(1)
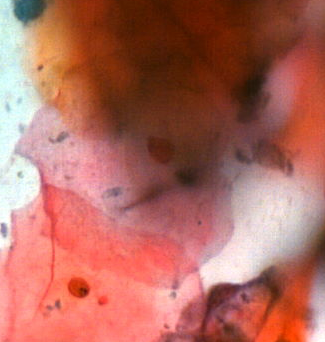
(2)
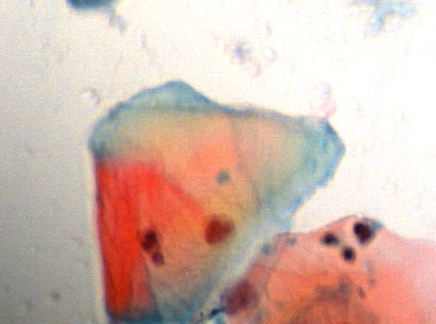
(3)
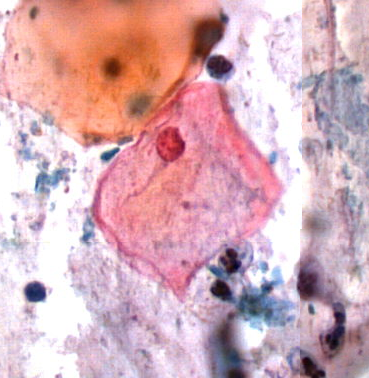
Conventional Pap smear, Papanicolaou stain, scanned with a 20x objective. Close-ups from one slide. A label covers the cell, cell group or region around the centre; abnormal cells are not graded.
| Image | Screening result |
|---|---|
| 1 | no epithelial abnormality (NILM) |
| 2 | no epithelial abnormality (NILM) |
| 3 | no epithelial abnormality (NILM) |